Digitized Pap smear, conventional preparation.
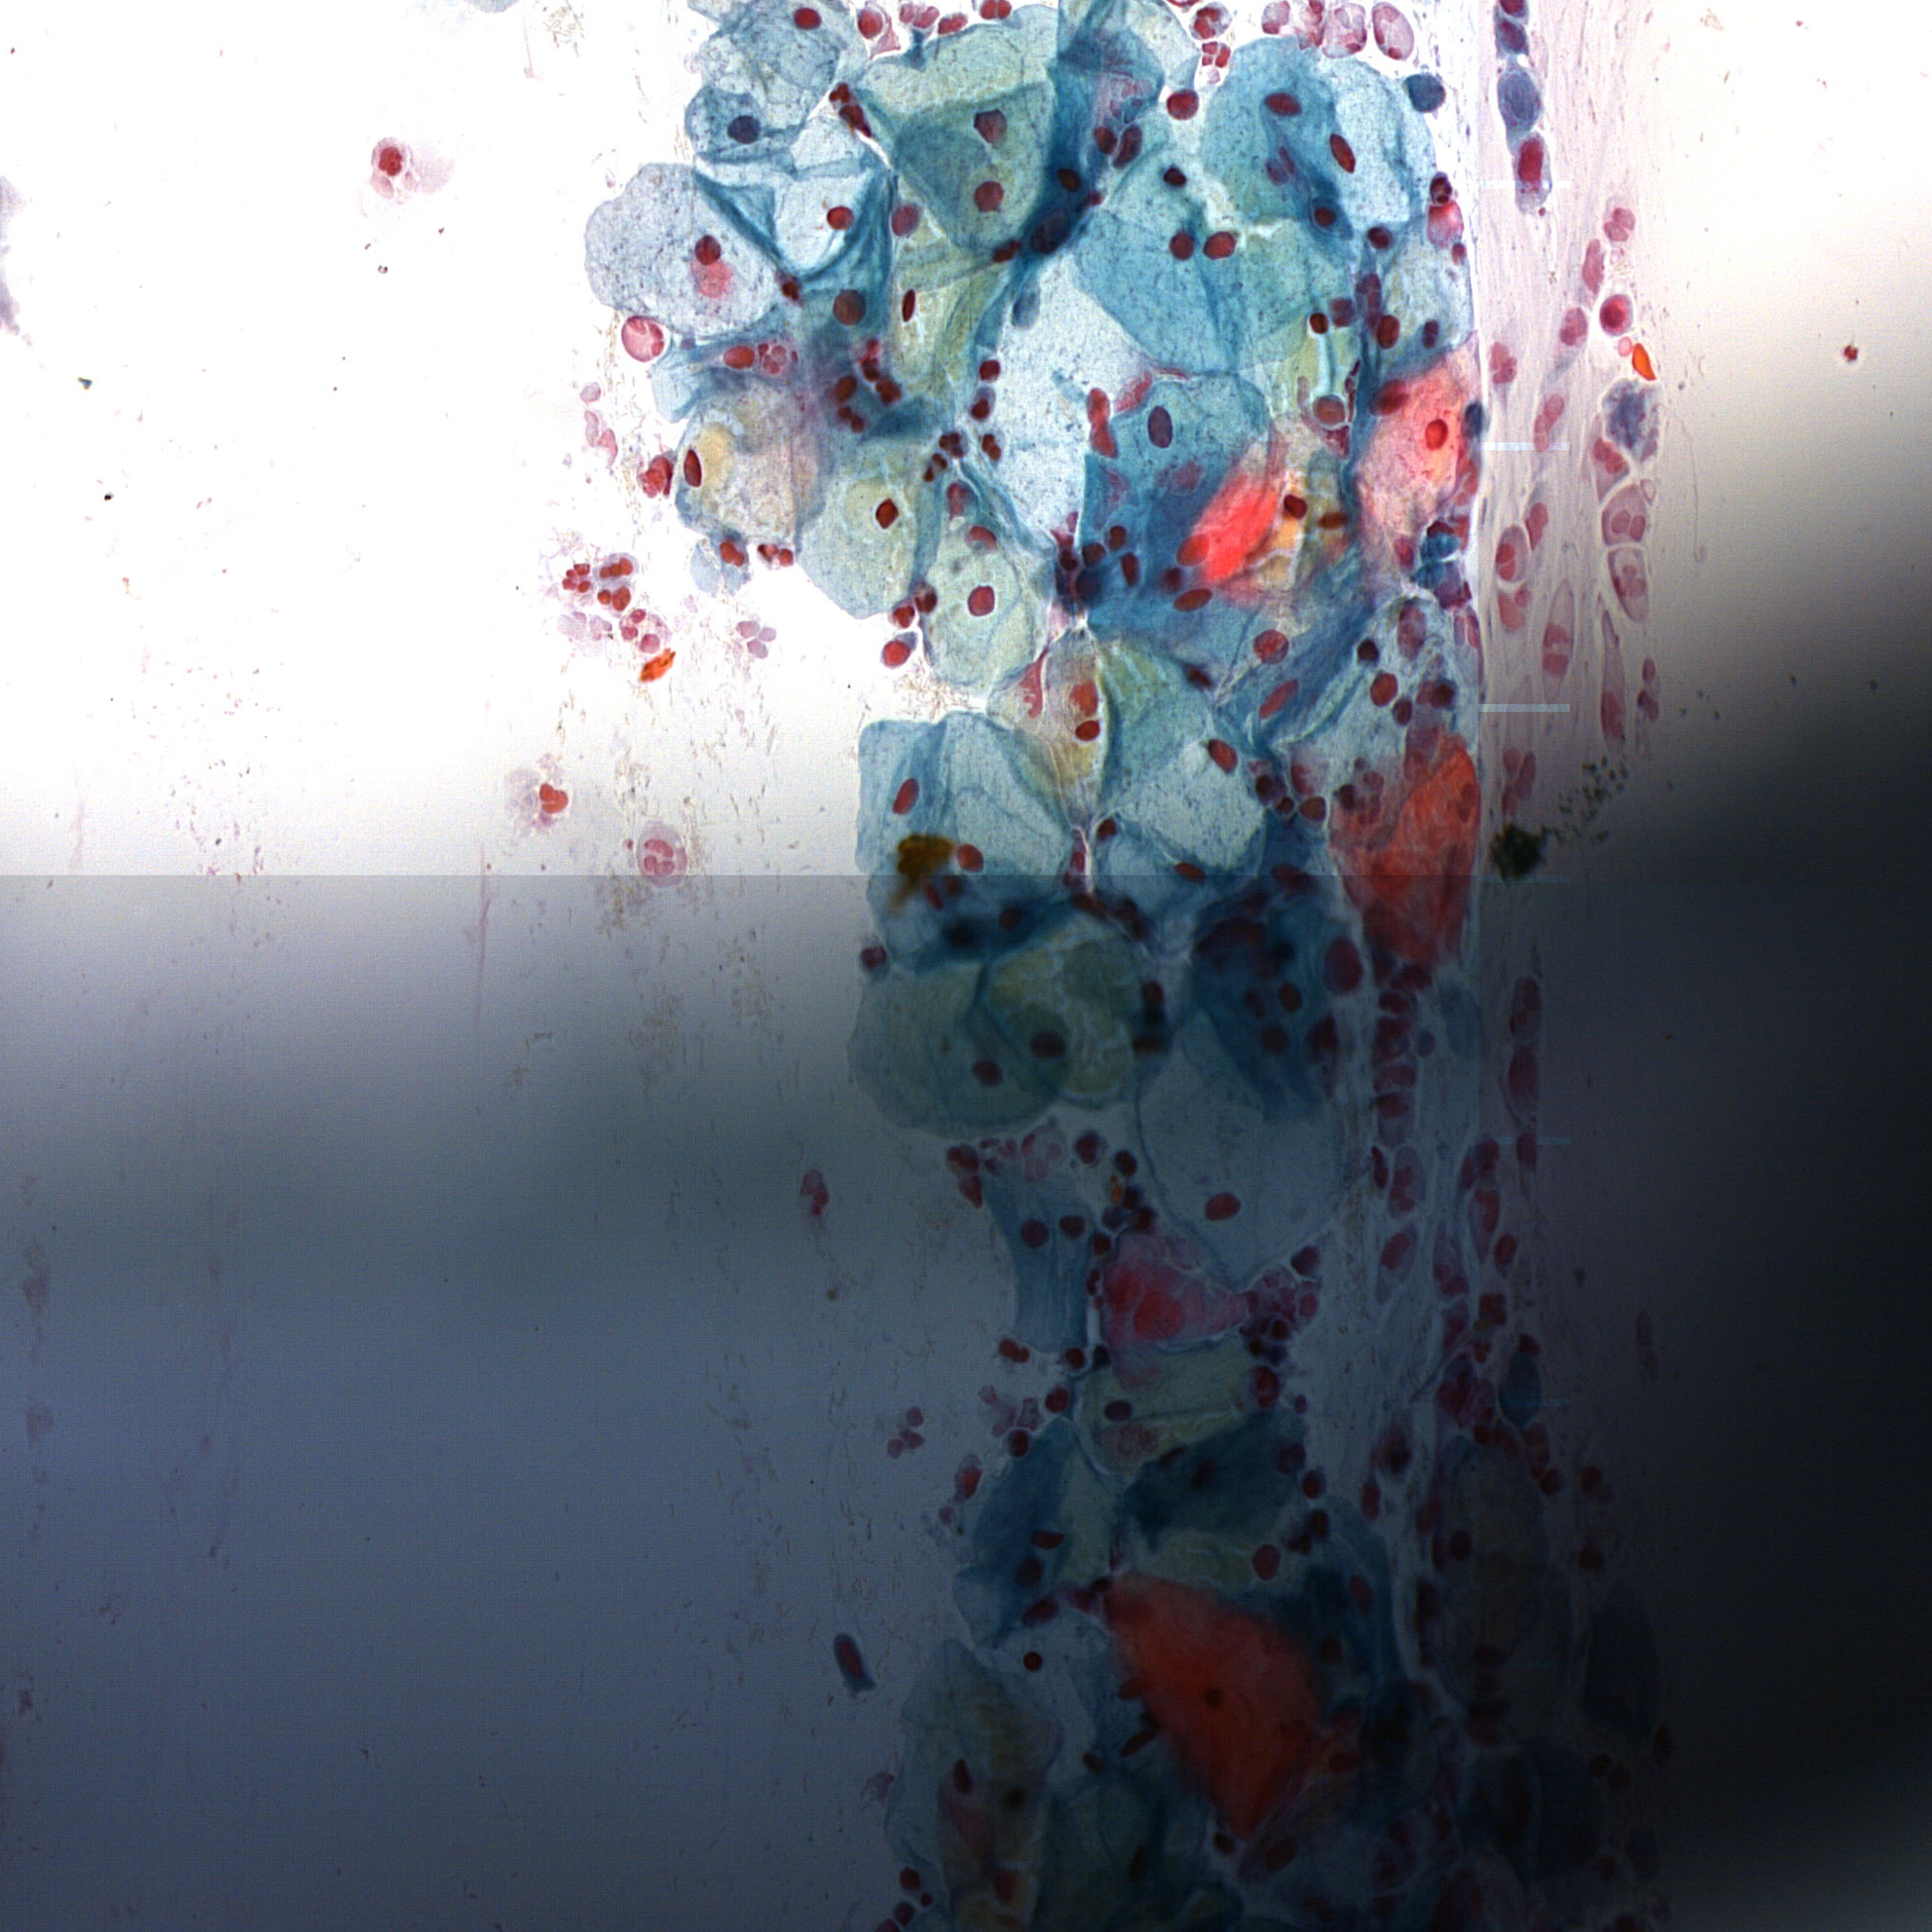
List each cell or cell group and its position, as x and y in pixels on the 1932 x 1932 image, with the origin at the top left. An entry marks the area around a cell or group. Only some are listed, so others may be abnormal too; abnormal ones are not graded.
- x=772, y=89: epithelial cell abnormality
- x=1013, y=171: normal cells (NILM)
- x=1338, y=614: normal cells (NILM)
- x=955, y=648: normal cells (NILM)
- x=950, y=798: normal cells (NILM)
- x=977, y=931: normal cells (NILM)
- x=964, y=1074: normal cells (NILM)